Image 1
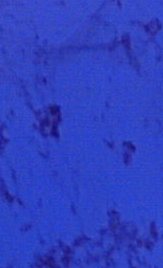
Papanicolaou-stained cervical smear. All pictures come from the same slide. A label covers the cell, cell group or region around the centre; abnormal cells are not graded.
Screening result: not interpretable
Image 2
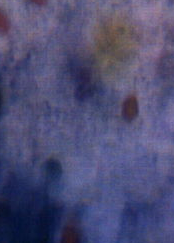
Screening result: not interpretable
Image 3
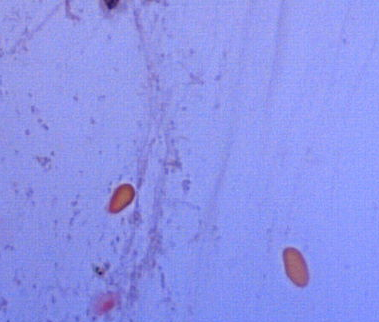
Screening result: not interpretable
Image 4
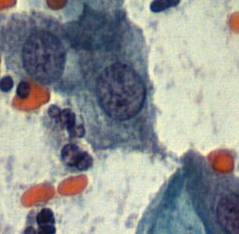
Screening result: abnormal cells (epithelial cell abnormality)
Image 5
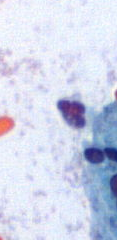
Screening result: not interpretable